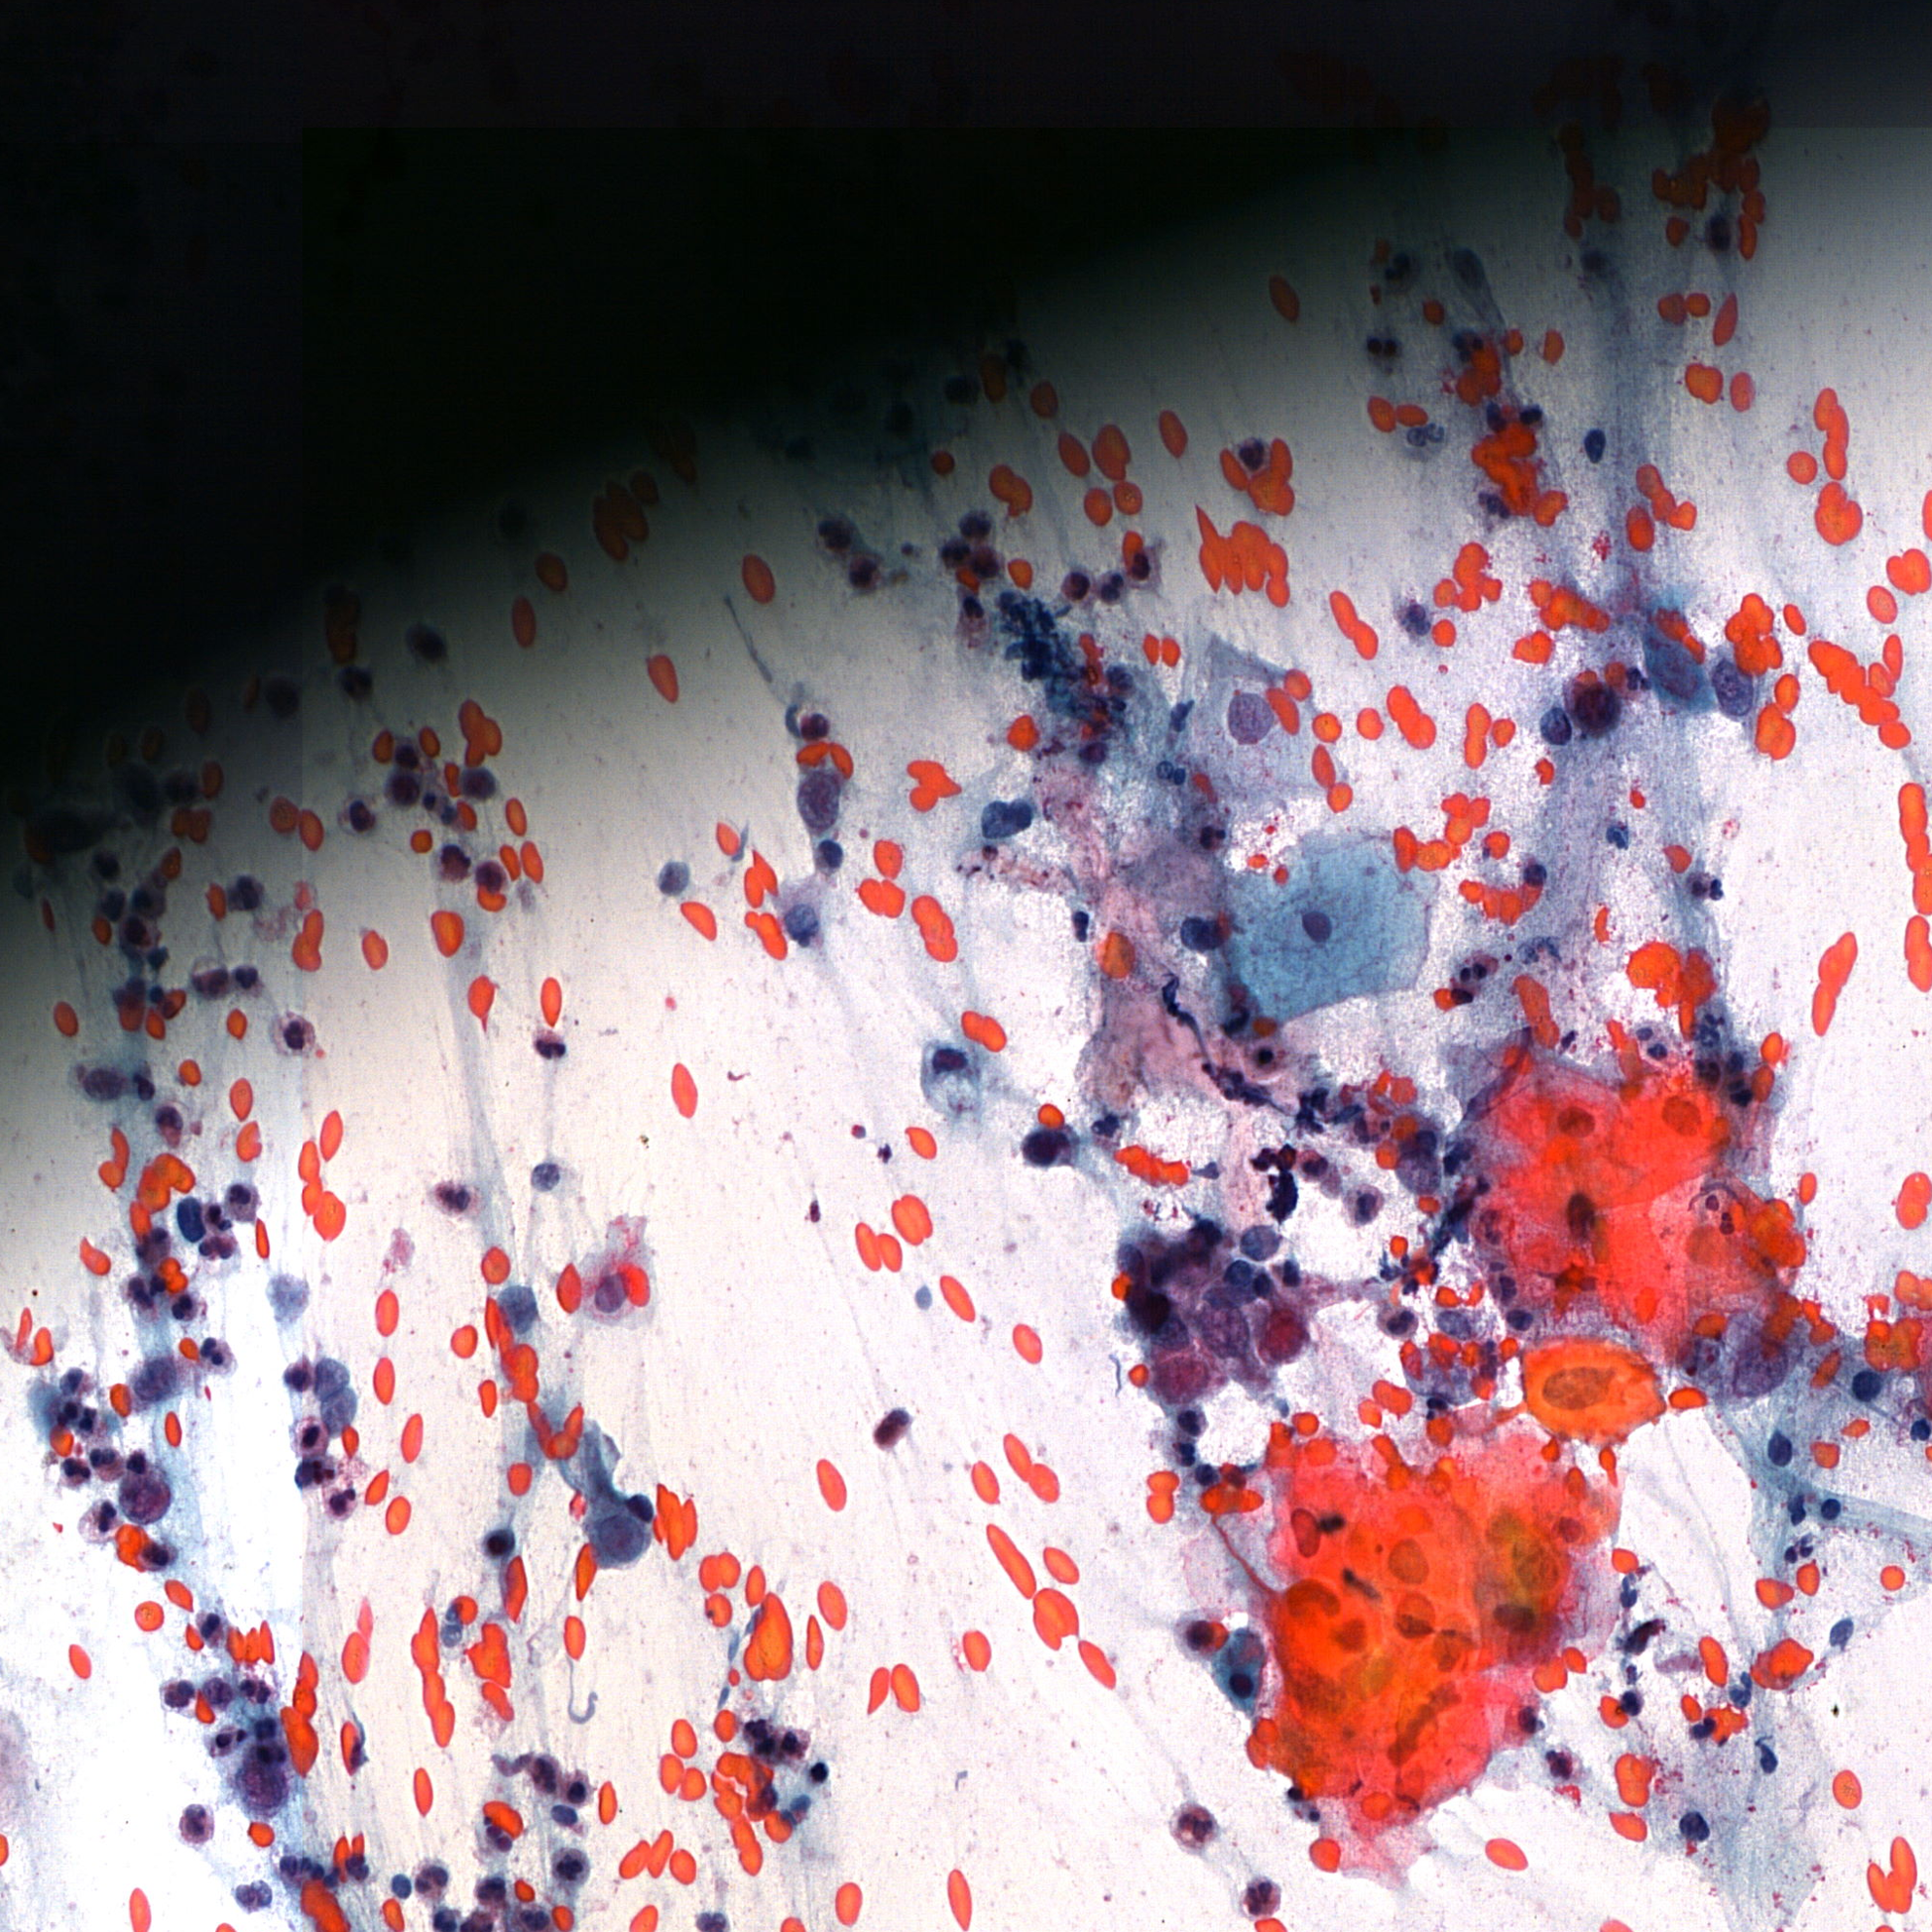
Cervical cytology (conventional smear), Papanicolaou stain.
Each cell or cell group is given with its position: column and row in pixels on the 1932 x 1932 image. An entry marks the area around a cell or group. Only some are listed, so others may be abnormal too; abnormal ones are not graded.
Normal cells (NILM) at column 1319, row 934
Abnormal epithelial cells at column 1616, row 1212
Abnormal epithelial cells at column 45, row 1427
Abnormal epithelial cells at column 1437, row 1586
Abnormal epithelial cells at column 279, row 1763